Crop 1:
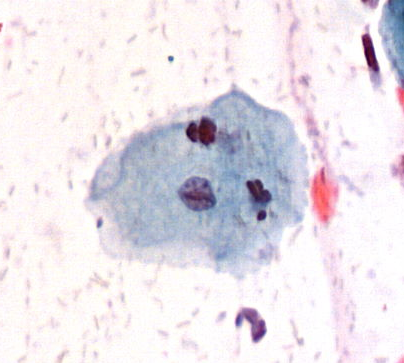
Cervical cytology (conventional smear), Papanicolaou stain.
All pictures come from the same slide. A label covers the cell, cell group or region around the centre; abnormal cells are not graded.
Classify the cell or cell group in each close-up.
Read as no epithelial abnormality (NILM).
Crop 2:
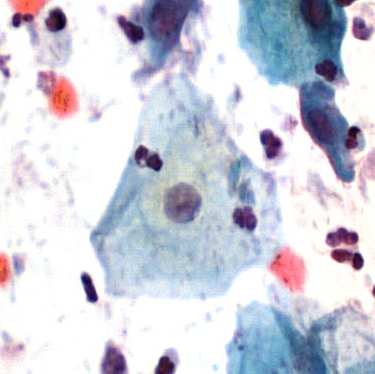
Seen here: no epithelial abnormality (NILM).
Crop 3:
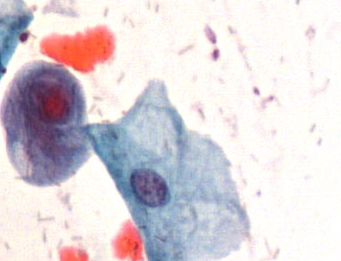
No epithelial abnormality (NILM).
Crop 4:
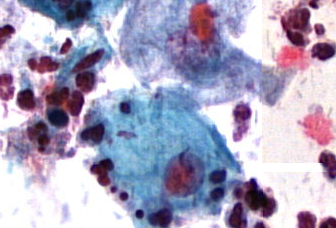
Interpretation: no epithelial abnormality (NILM).
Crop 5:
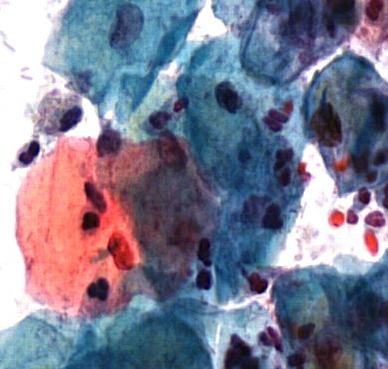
Read as no epithelial abnormality (NILM).